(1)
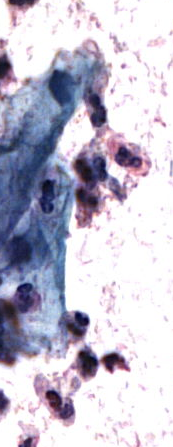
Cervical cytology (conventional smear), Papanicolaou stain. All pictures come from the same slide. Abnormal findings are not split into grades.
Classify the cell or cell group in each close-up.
Interpretation: normal, NILM.
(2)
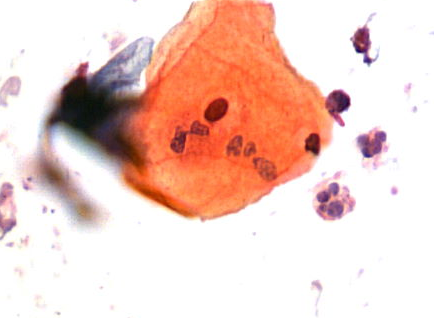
Interpretation: normal, NILM.
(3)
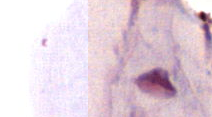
Classified as normal, NILM.
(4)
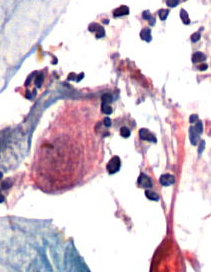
Seen here: epithelial cell abnormality.
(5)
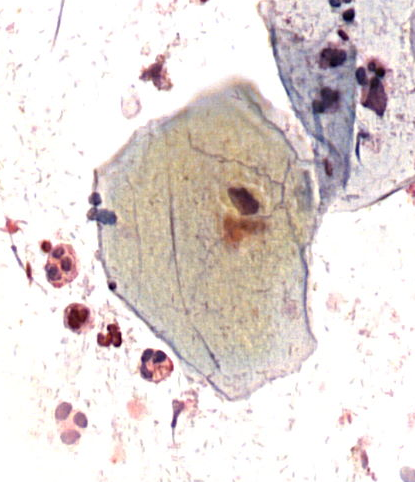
Interpretation: normal, NILM.